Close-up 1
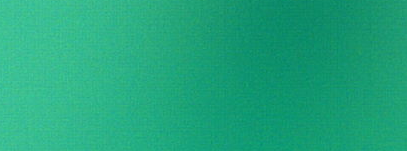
Cervical cytology (conventional smear), Papanicolaou stain.
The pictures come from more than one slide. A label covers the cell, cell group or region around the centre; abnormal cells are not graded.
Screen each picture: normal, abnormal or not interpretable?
Classified as unsuitable for assessment.
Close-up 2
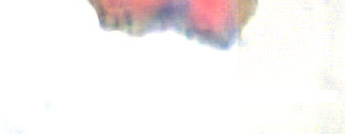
Read as unsuitable for assessment.
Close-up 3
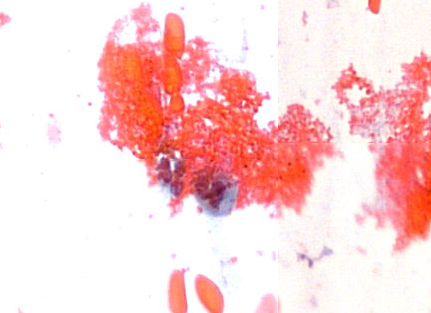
Read as unsuitable for assessment.